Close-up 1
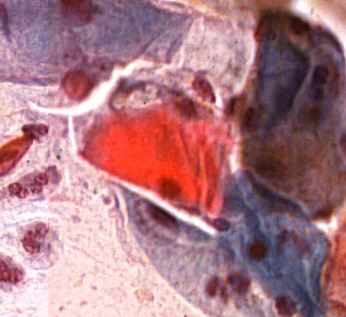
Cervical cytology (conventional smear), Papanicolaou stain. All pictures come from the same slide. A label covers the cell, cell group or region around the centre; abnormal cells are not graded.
Screening result: normal, NILM
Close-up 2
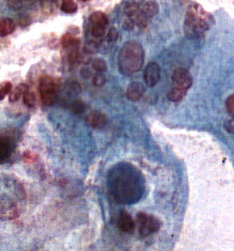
Screening result: abnormal epithelial cells
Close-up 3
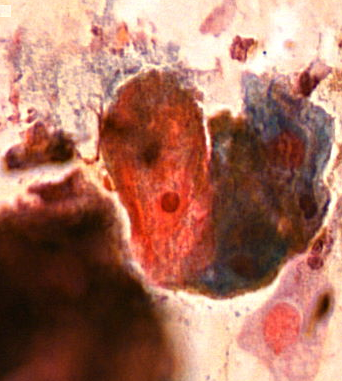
Screening result: normal, NILM
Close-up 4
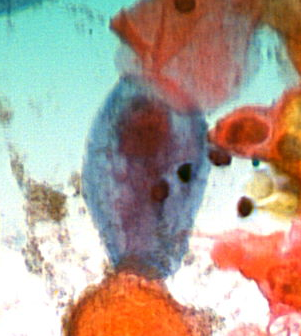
Screening result: abnormal epithelial cells